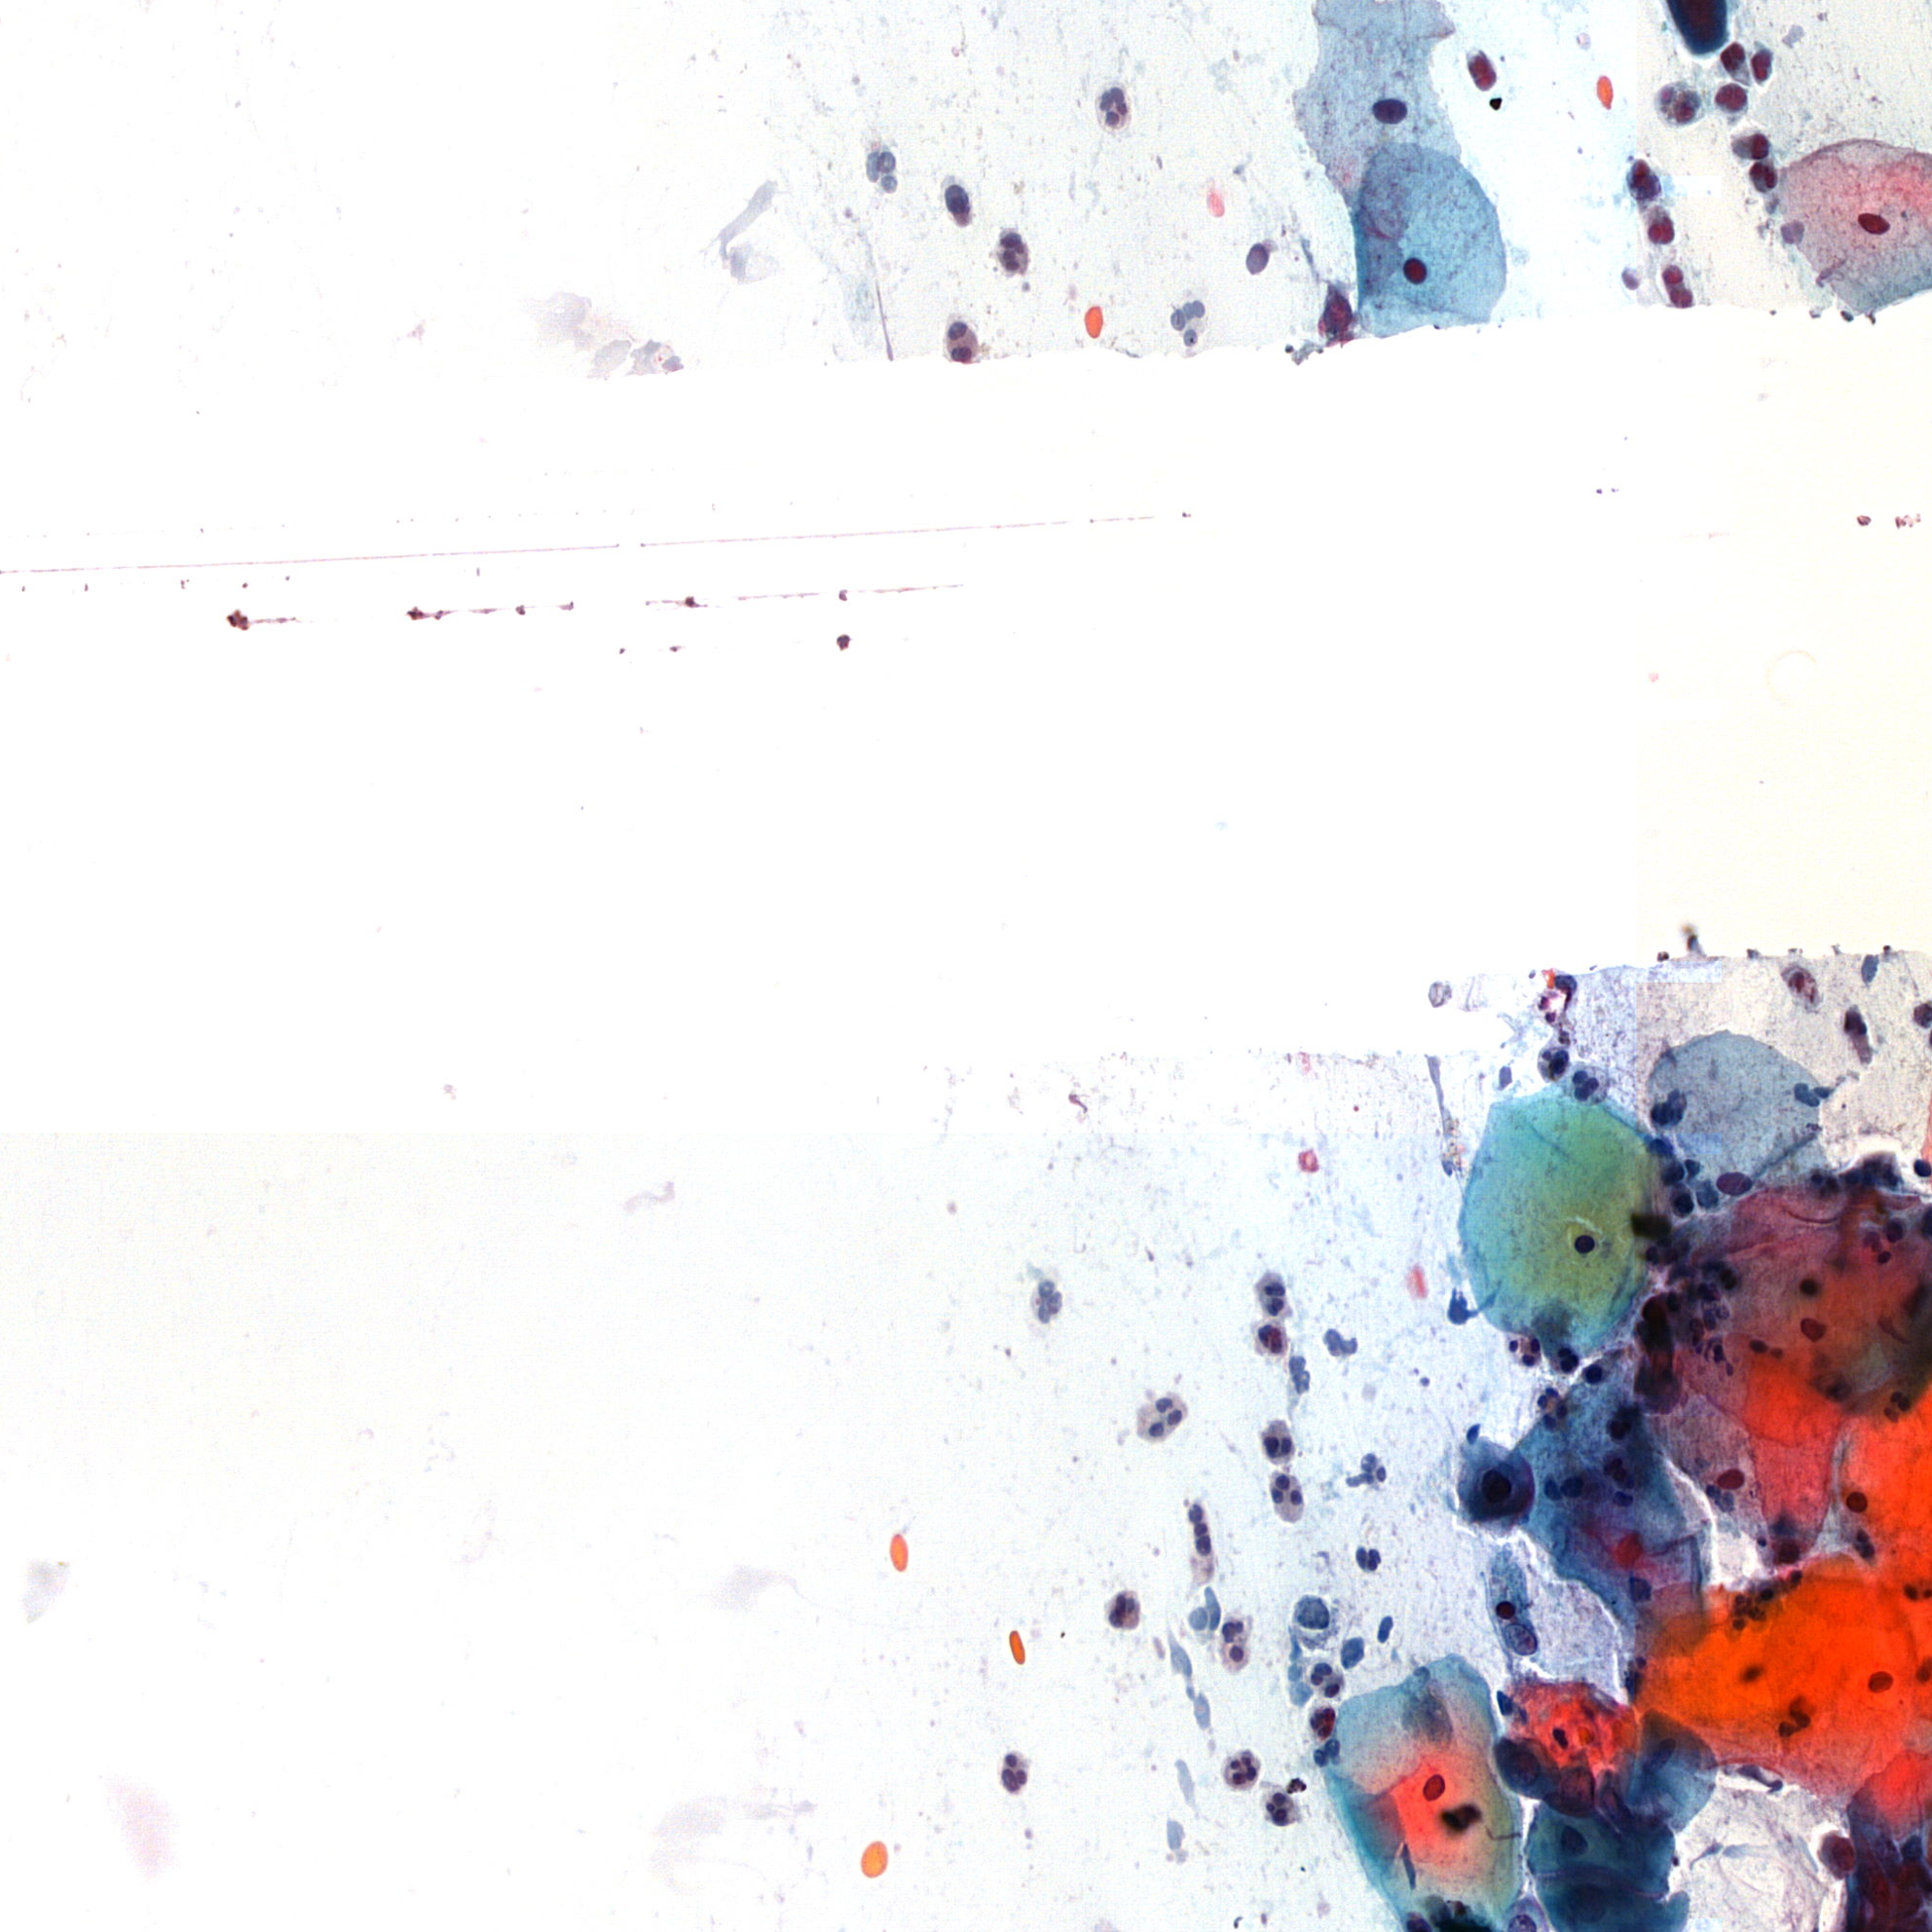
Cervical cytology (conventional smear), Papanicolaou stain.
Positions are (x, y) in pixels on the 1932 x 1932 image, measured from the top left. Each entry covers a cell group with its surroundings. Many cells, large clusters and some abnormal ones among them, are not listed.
Negative for intraepithelial lesion or malignancy (NILM): (1406, 210); (1834, 227)